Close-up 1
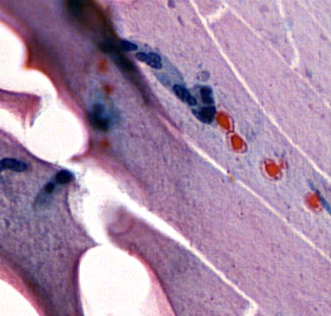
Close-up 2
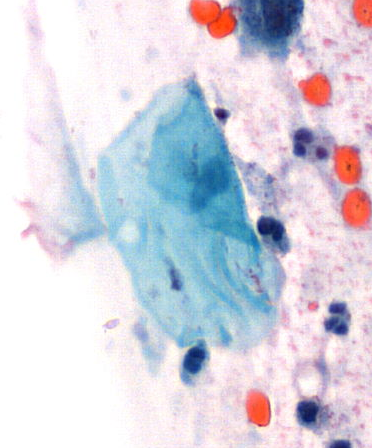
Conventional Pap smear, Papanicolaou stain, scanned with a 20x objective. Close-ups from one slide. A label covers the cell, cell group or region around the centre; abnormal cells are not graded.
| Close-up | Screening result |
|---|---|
| 1 | not suitable for evaluation |
| 2 | no epithelial abnormality (NILM) |